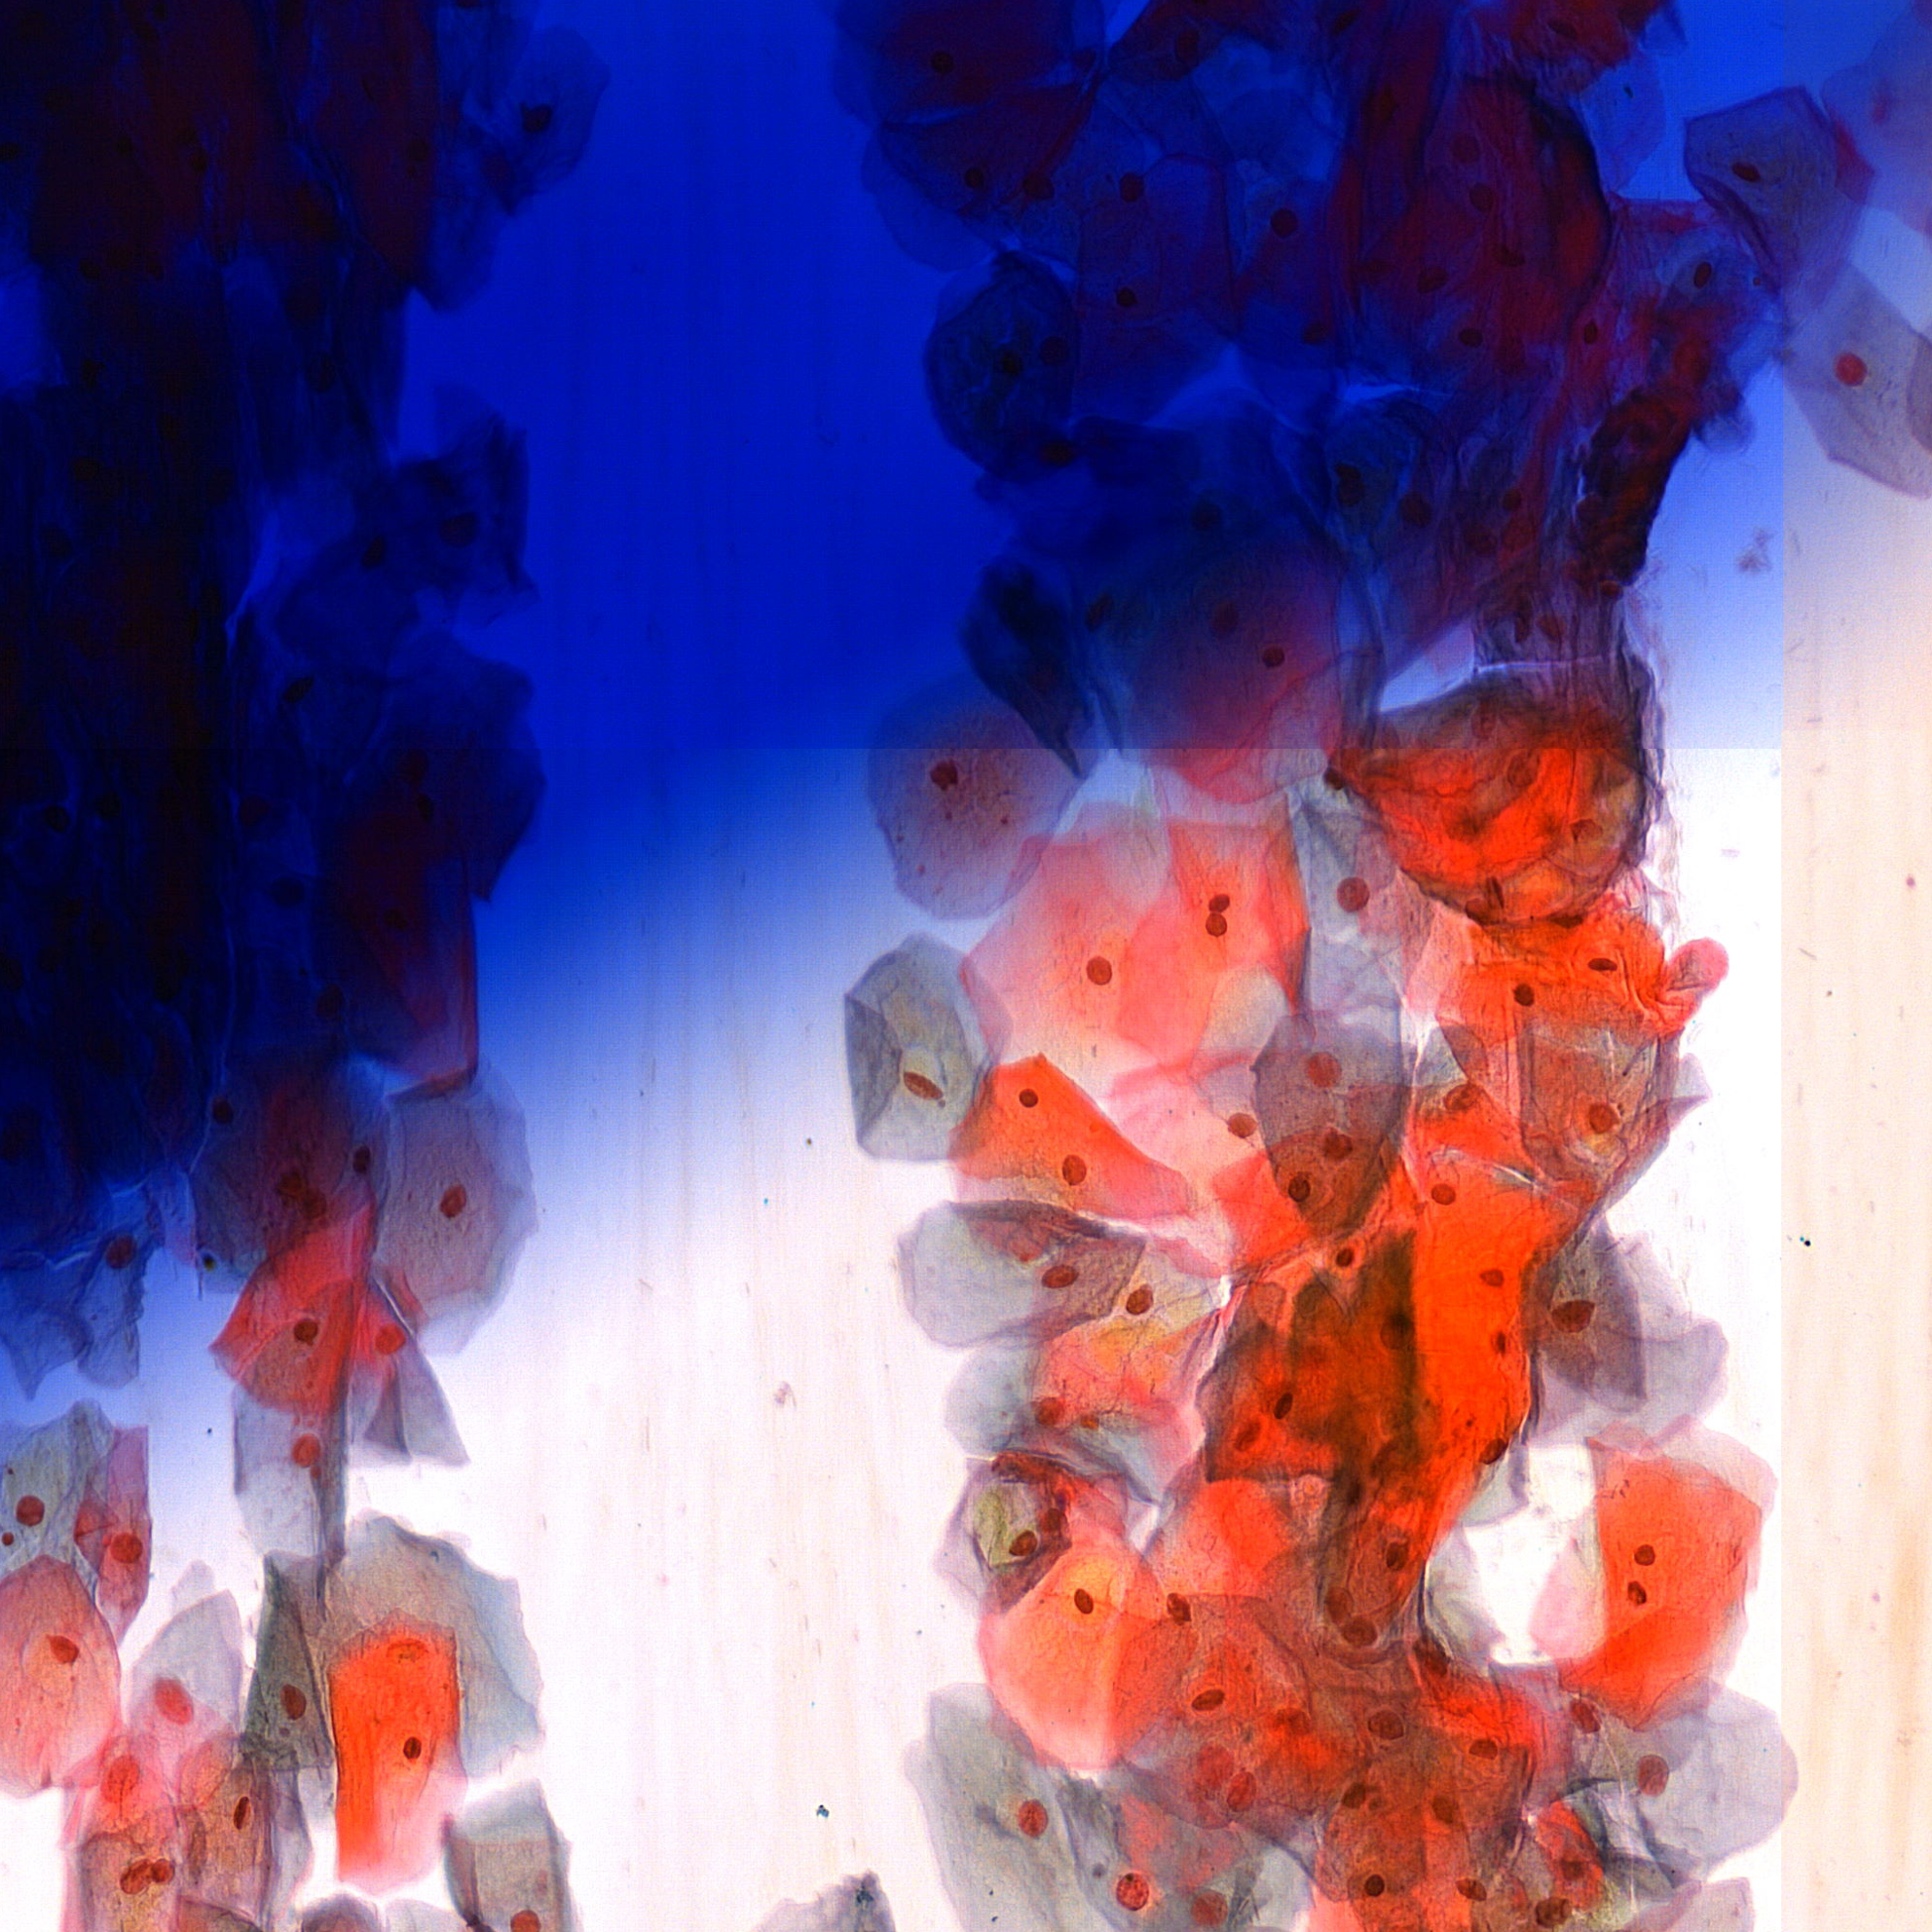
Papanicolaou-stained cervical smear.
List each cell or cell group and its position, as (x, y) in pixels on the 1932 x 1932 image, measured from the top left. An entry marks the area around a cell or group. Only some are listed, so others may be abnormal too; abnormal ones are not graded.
Normal cells (NILM): (1142, 928); (1055, 1137); (502, 1186); (348, 1277); (69, 1385); (1662, 1592)
Unsuitable for assessment: (1874, 423)